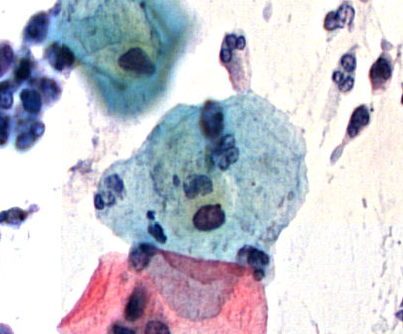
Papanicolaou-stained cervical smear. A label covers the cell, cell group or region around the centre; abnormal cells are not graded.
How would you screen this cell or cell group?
Read as no epithelial abnormality (NILM).